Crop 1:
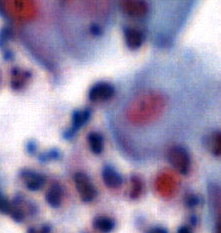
Digitized Pap smear, conventional preparation.
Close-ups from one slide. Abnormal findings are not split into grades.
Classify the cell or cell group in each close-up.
Classified as not interpretable.
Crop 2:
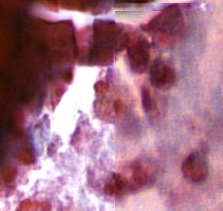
Not interpretable.
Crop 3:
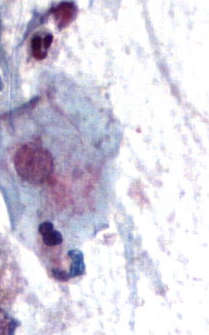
Not interpretable.
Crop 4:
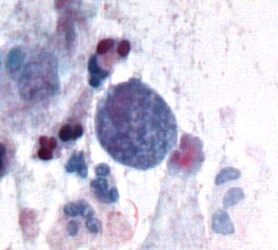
Seen here: not interpretable.
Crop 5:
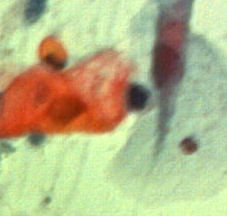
Not interpretable.
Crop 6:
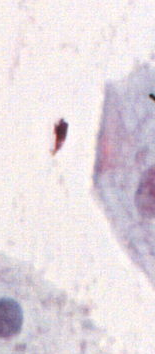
Classified as not interpretable.
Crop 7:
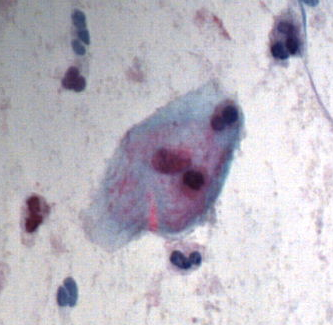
Classified as not interpretable.
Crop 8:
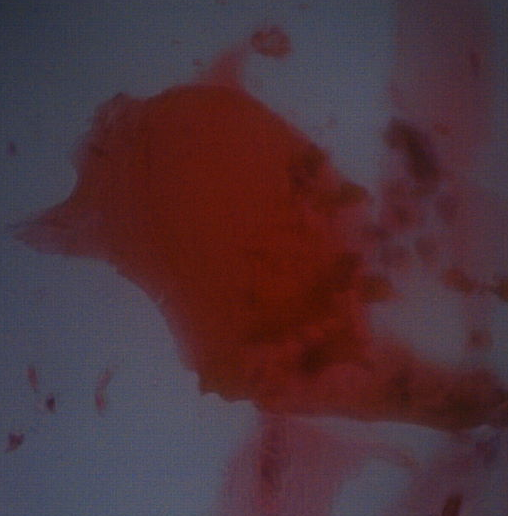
Classified as not interpretable.